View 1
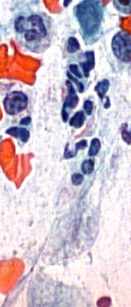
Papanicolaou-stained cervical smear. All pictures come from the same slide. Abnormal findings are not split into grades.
Screening result: not suitable for evaluation
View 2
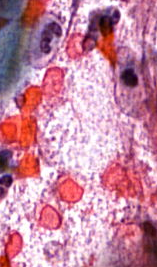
Screening result: not suitable for evaluation
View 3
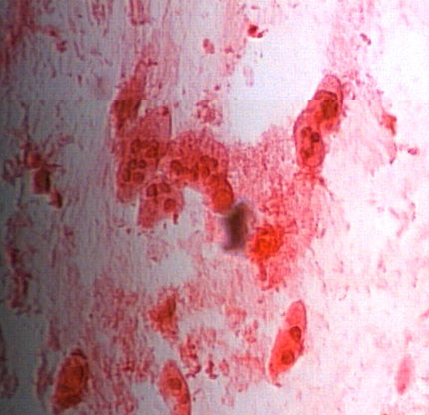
Screening result: not suitable for evaluation